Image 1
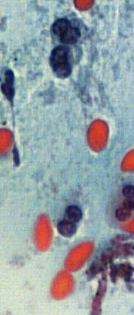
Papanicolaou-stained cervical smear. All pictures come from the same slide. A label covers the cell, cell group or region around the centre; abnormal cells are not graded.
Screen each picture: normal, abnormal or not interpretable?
Classified as not interpretable.
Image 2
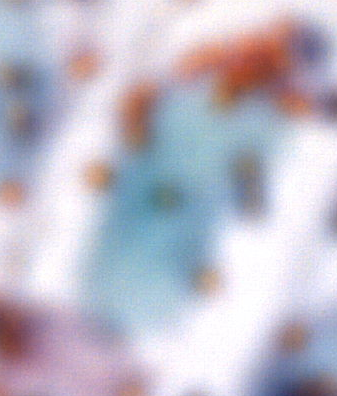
Read as not interpretable.
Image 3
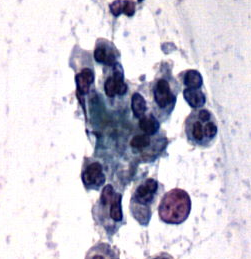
Interpretation: not interpretable.
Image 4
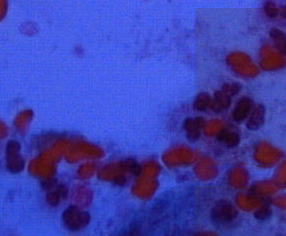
Not interpretable.
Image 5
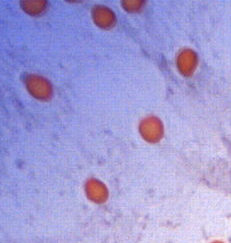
Read as not interpretable.